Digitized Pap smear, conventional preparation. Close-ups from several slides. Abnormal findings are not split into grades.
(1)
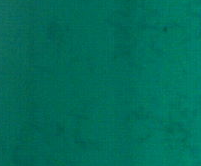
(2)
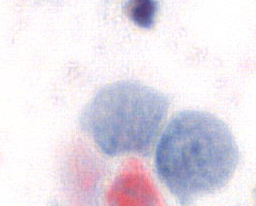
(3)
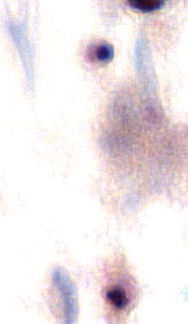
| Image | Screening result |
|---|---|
| 1 | not interpretable |
| 2 | not interpretable |
| 3 | not interpretable |